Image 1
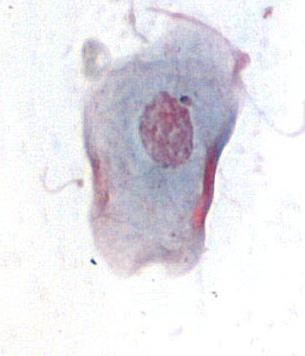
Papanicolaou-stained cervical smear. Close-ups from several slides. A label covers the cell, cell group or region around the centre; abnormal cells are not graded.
{"screening_result": "abnormal cells (epithelial cell abnormality)"}
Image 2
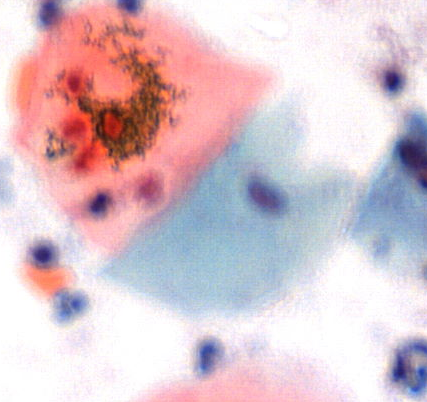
{"screening_result": "not interpretable"}
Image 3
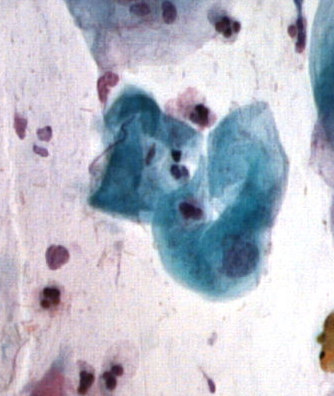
{"screening_result": "normal cells (NILM)"}
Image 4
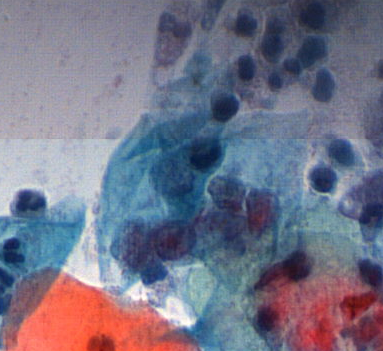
{"screening_result": "normal cells (NILM)"}
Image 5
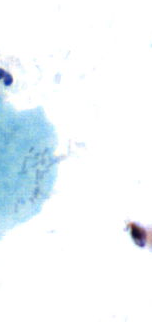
{"screening_result": "not interpretable"}